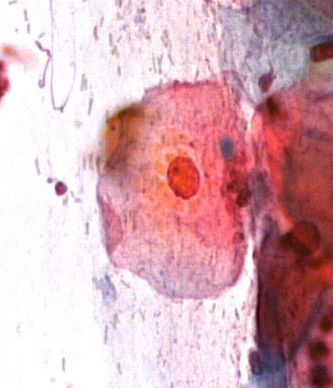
Cervical cytology (conventional smear), Papanicolaou stain.
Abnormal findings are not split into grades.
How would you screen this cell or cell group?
No epithelial abnormality (NILM).